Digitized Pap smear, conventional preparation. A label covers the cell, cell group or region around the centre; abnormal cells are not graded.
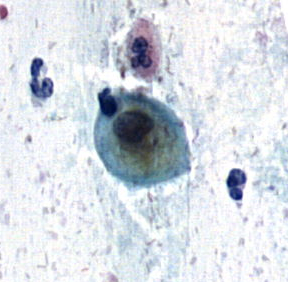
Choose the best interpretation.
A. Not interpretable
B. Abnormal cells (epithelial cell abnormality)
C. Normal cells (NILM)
B. Abnormal cells (epithelial cell abnormality)